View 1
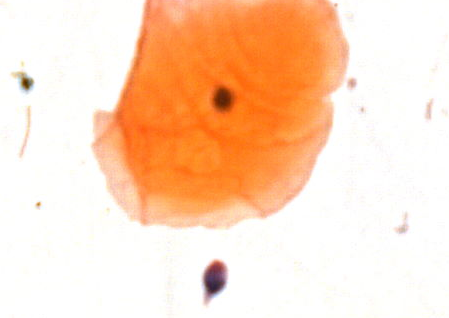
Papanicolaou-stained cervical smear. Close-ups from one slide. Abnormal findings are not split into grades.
Screening result: normal, NILM
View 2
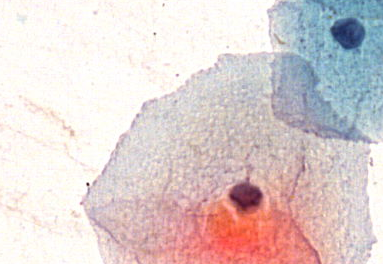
Screening result: normal, NILM
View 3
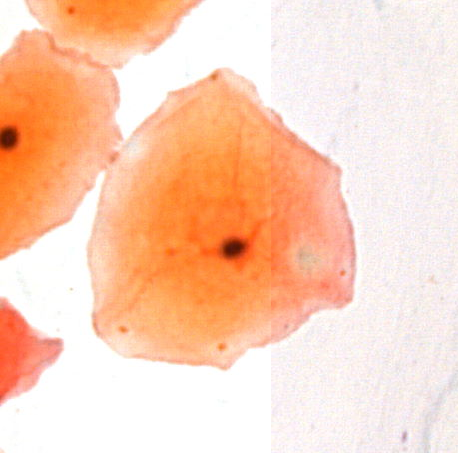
Screening result: normal, NILM
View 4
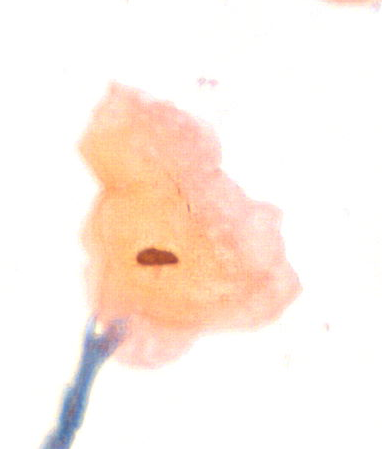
Screening result: normal, NILM
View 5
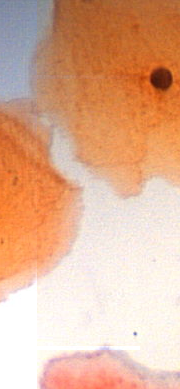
Screening result: normal, NILM
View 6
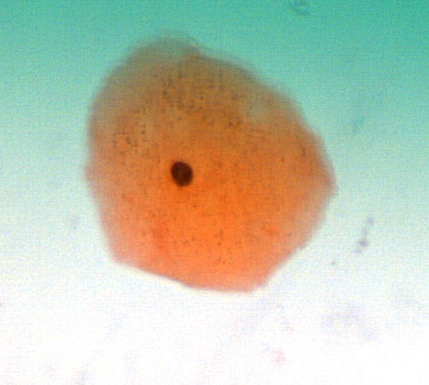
Screening result: normal, NILM
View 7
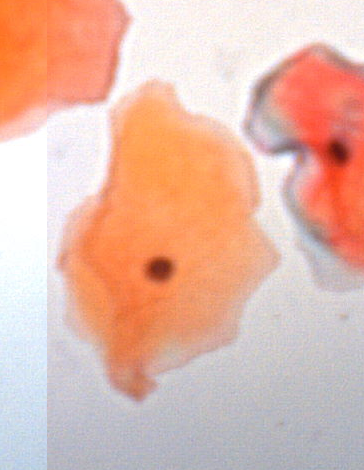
Screening result: normal, NILM
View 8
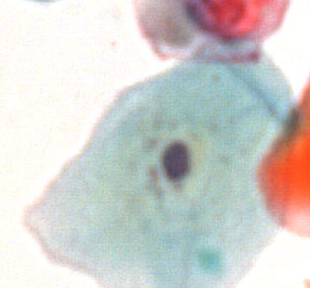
Screening result: normal, NILM